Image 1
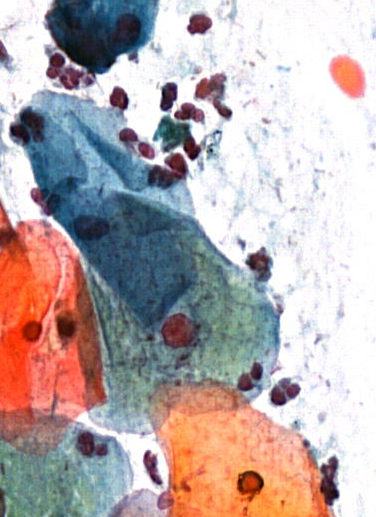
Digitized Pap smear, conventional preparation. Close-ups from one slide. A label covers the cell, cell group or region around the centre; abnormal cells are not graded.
Read as no epithelial abnormality (NILM).
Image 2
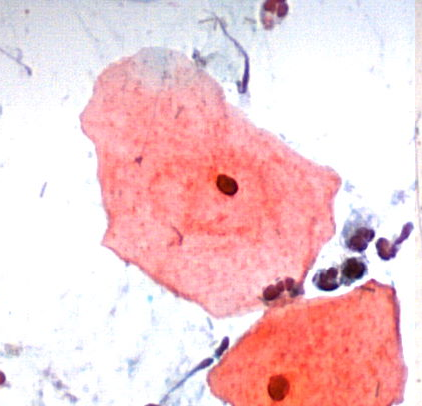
No epithelial abnormality (NILM).
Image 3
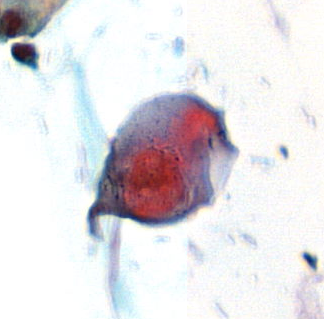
Classified as abnormal epithelial cells.
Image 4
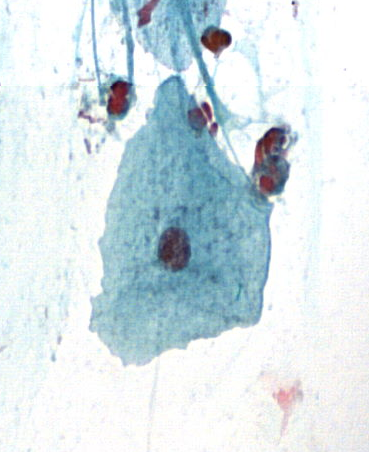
No epithelial abnormality (NILM).
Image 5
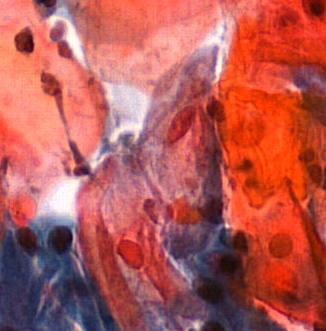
No epithelial abnormality (NILM).